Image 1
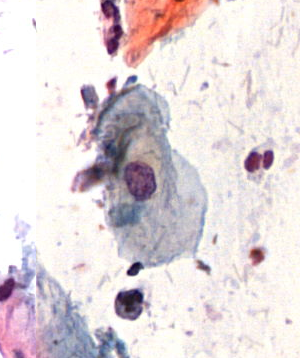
Conventional Pap smear, Papanicolaou stain, scanned with a 20x objective.
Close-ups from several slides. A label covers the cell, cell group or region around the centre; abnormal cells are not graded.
Screening result: no epithelial abnormality (NILM)
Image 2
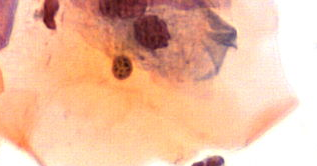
Screening result: no epithelial abnormality (NILM)